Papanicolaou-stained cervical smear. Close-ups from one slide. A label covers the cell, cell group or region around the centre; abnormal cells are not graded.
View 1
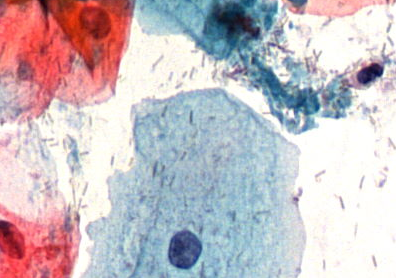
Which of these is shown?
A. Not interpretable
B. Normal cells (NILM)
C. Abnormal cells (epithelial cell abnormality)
B. Normal cells (NILM)
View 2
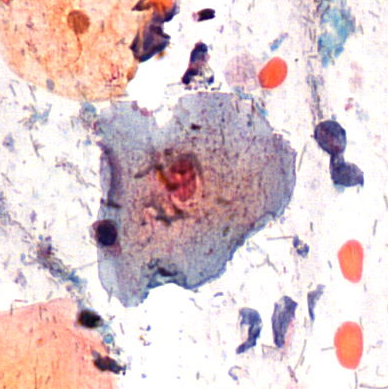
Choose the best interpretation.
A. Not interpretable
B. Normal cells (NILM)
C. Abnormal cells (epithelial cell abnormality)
B. Normal cells (NILM)